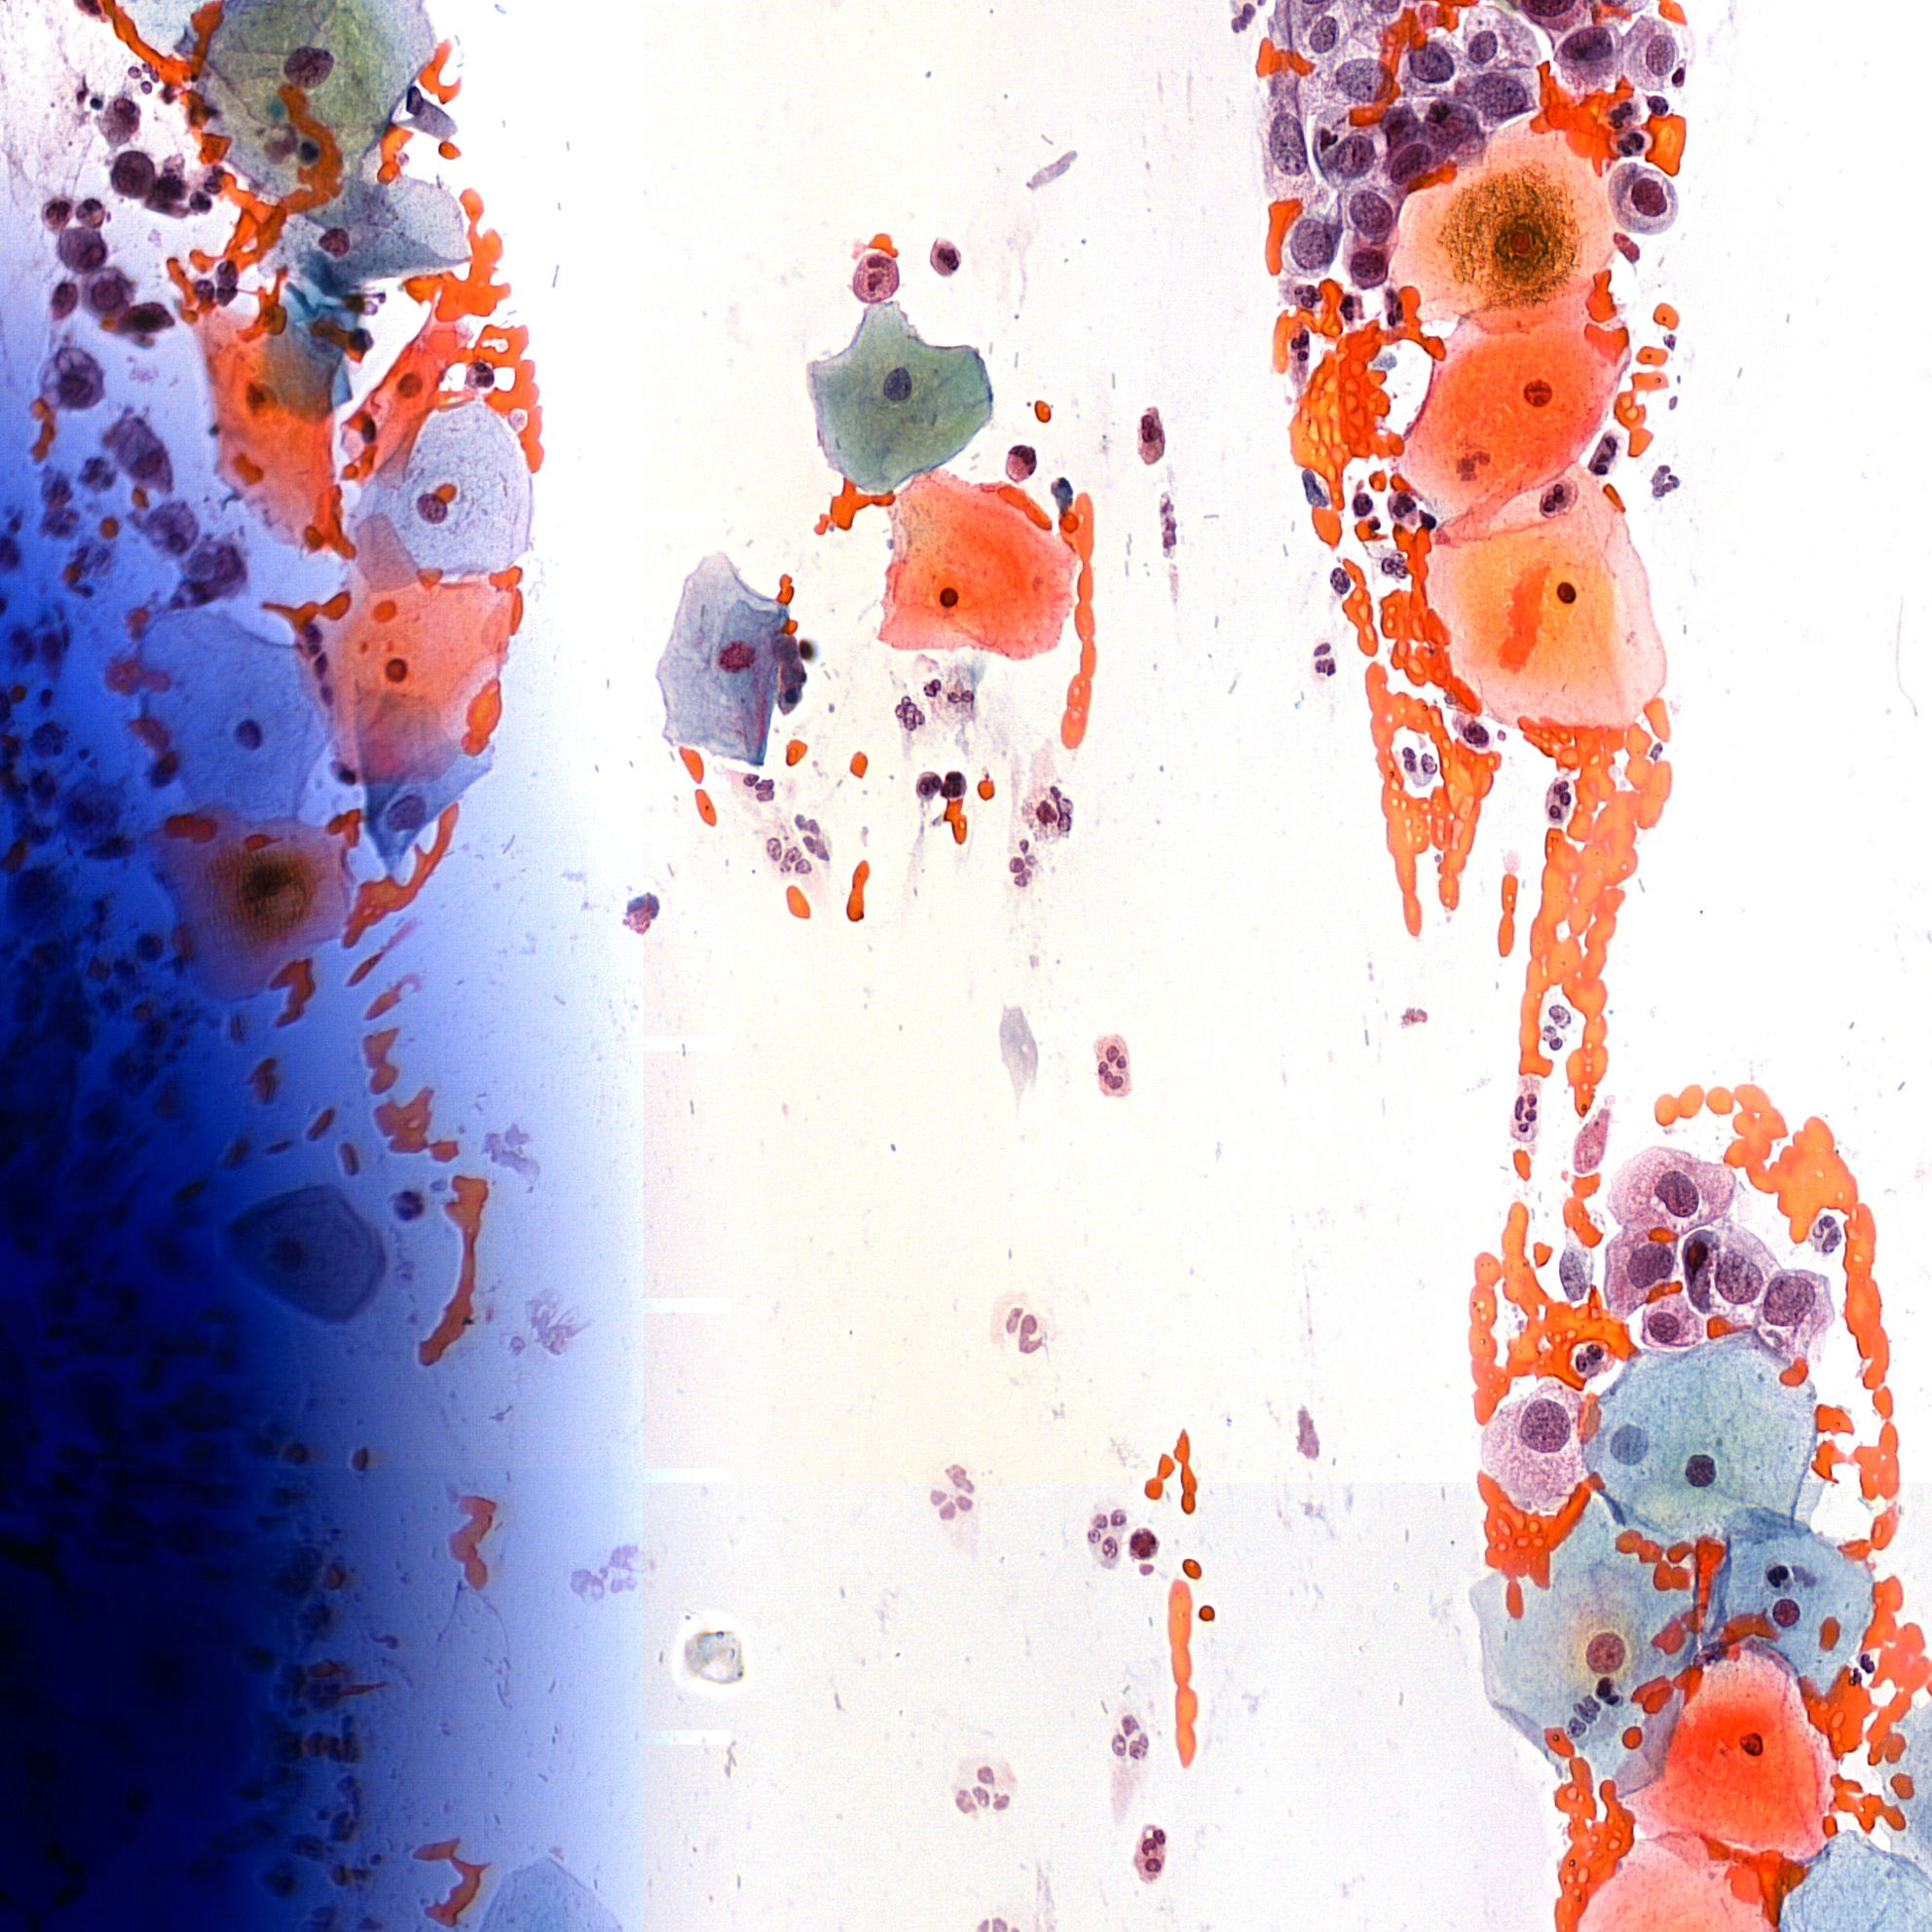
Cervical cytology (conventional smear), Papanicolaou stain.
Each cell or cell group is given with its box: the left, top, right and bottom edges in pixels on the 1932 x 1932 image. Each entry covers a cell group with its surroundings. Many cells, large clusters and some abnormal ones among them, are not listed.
Abnormal cells (epithelial cell abnormality): left=1531, top=1145, right=1758, bottom=1372
Not interpretable: left=1694, top=1751, right=1932, bottom=1932